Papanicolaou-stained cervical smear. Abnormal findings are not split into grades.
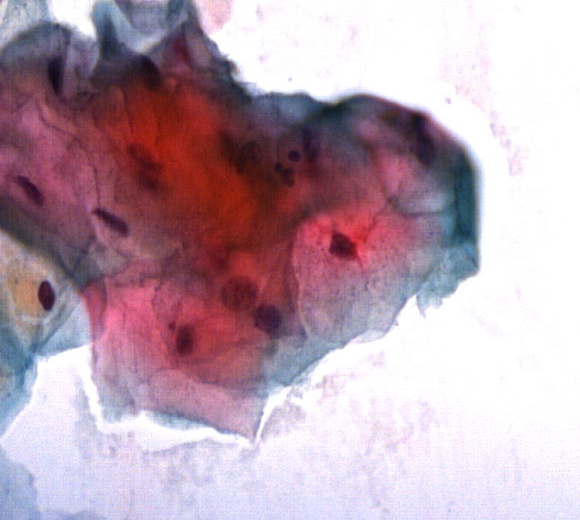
Screening result: unsuitable for assessment